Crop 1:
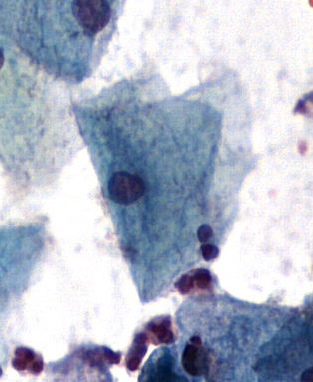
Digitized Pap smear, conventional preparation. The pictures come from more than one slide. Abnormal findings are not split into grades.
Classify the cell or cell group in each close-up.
Read as normal cells (NILM).
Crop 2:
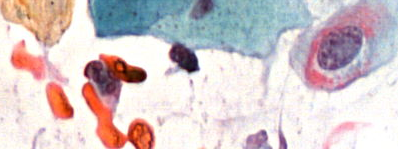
Interpretation: epithelial cell abnormality.
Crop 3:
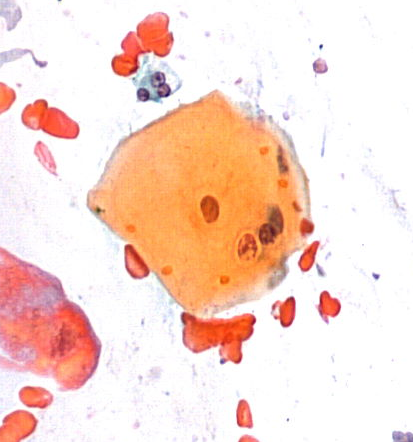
Normal cells (NILM).